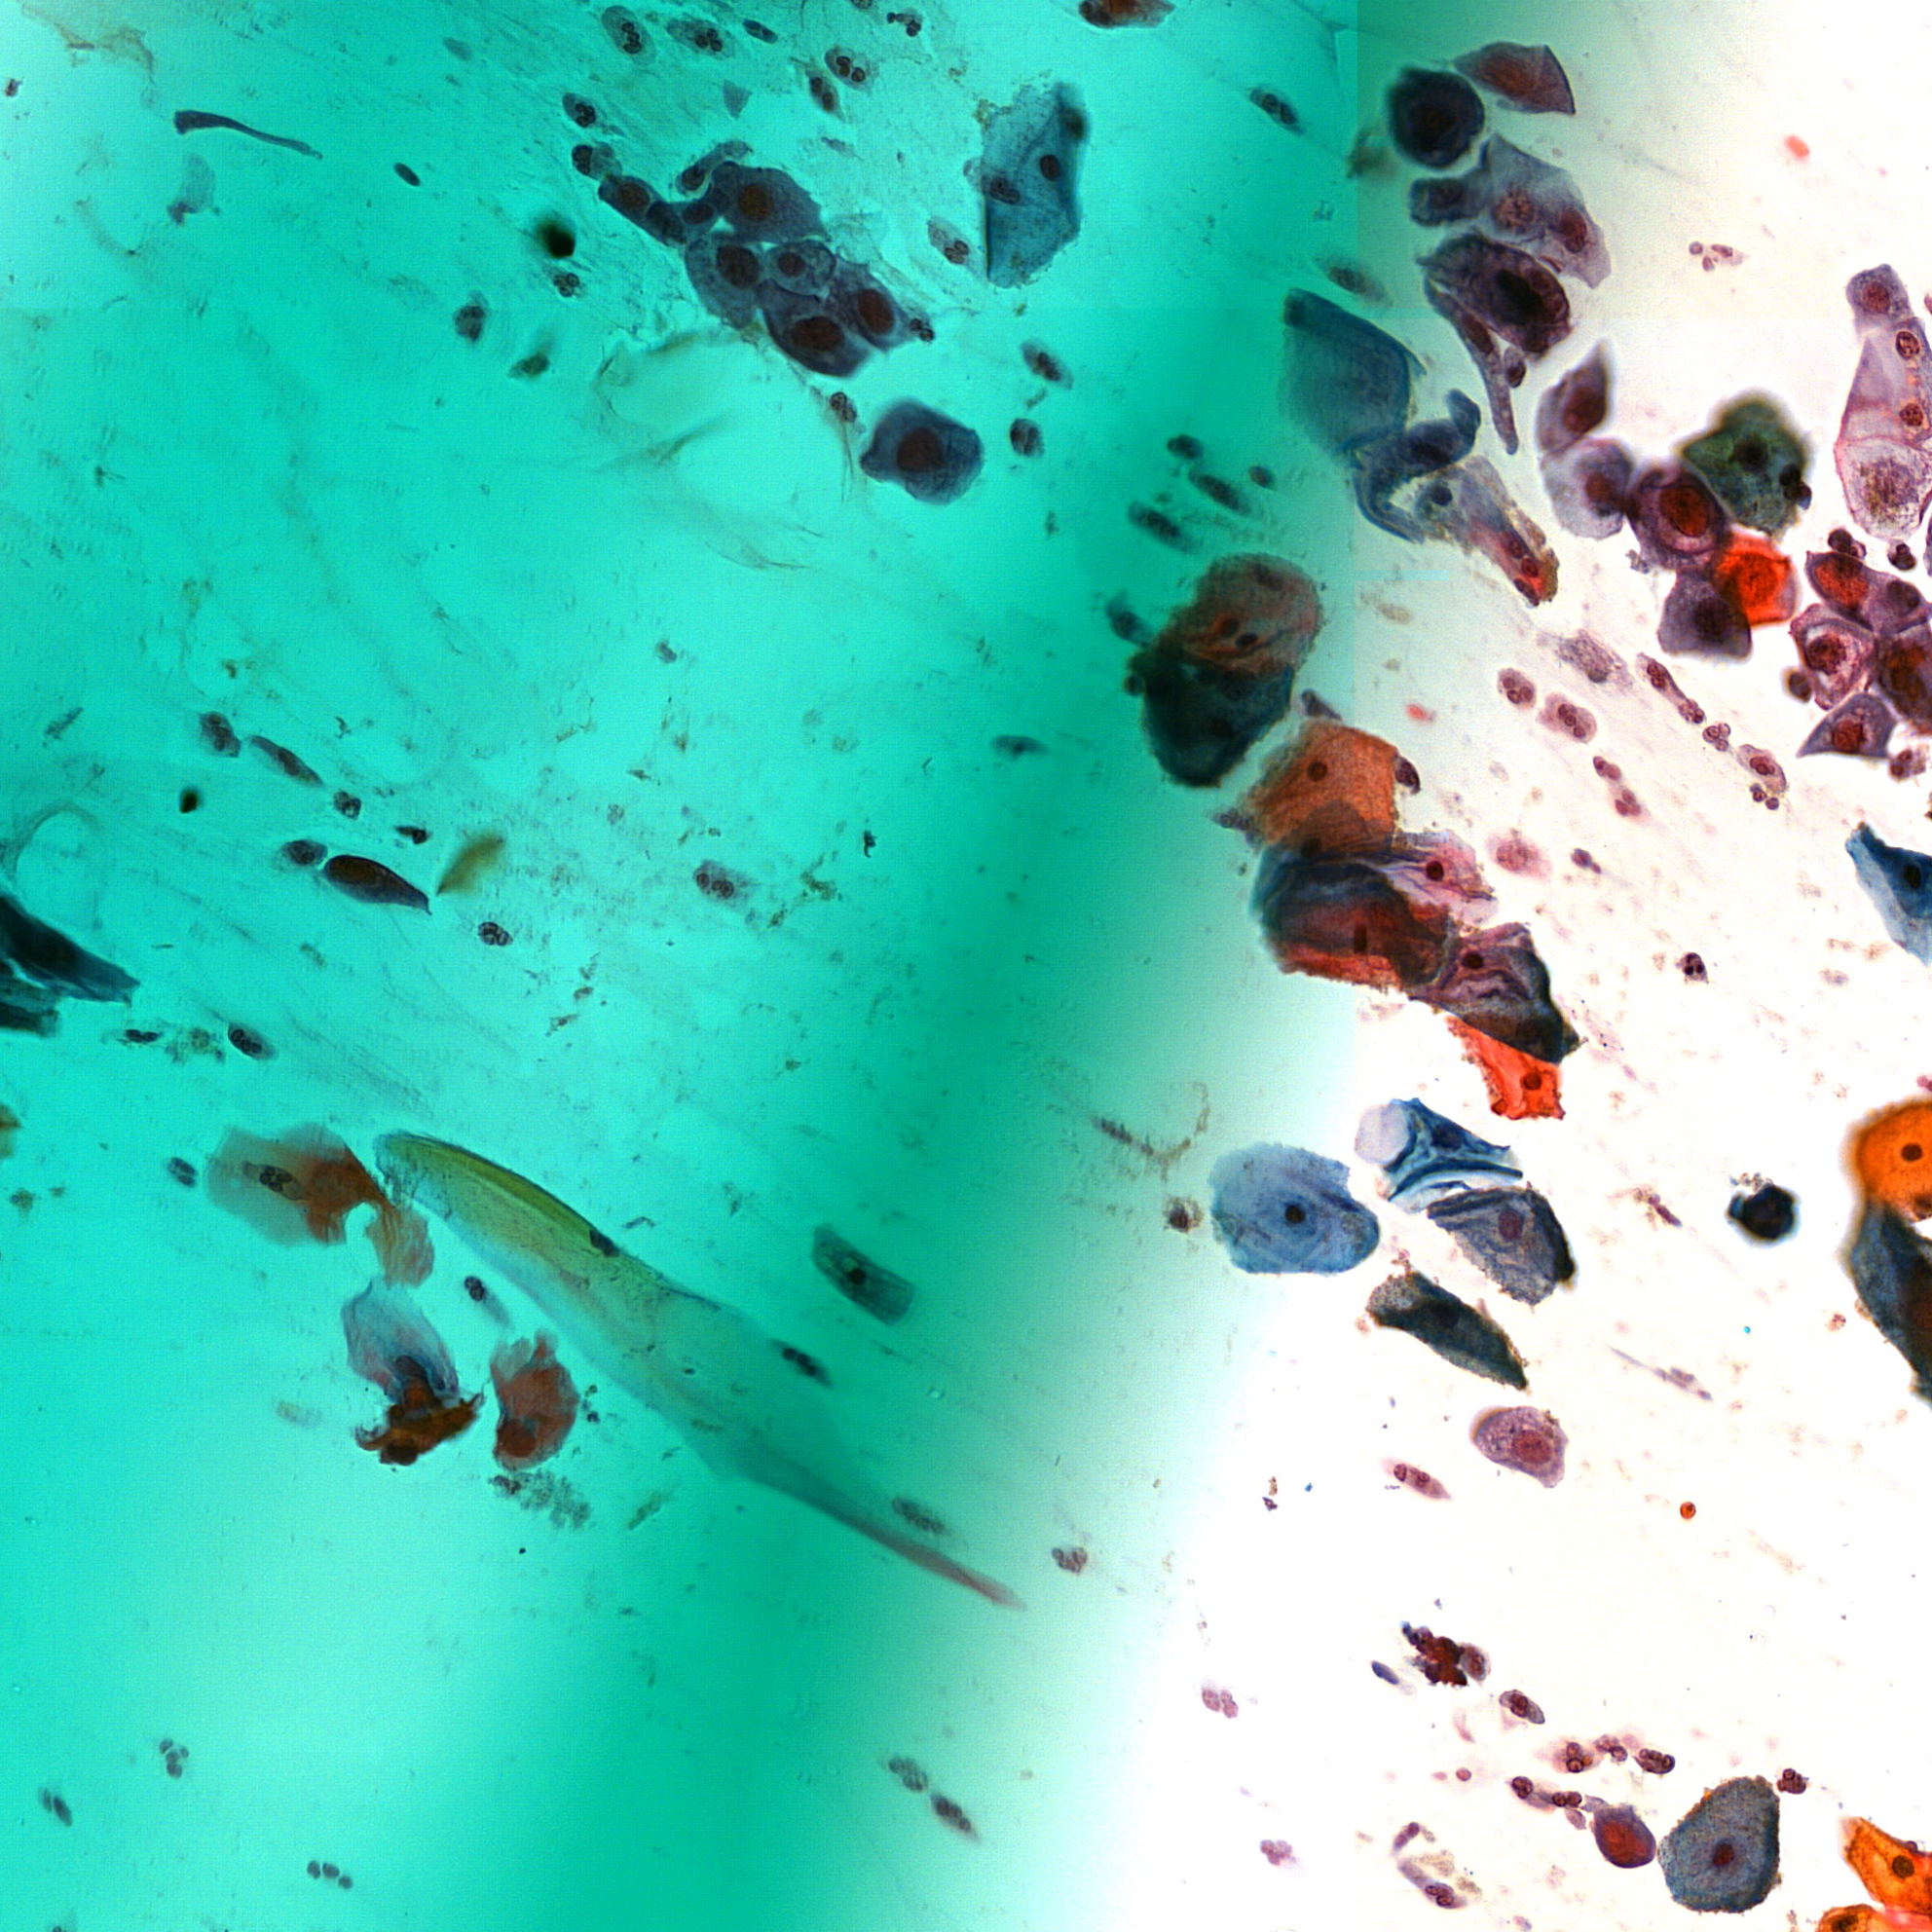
Conventional Pap smear, Papanicolaou stain, scanned with a 20x objective.
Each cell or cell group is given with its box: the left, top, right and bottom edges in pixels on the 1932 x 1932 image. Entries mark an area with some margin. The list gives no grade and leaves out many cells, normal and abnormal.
Epithelial cell abnormality: left=1749, top=233, right=1932, bottom=651; left=724, top=328, right=1011, bottom=591
Negative for intraepithelial lesion or malignancy (NILM): left=1807, top=1751, right=1932, bottom=1932